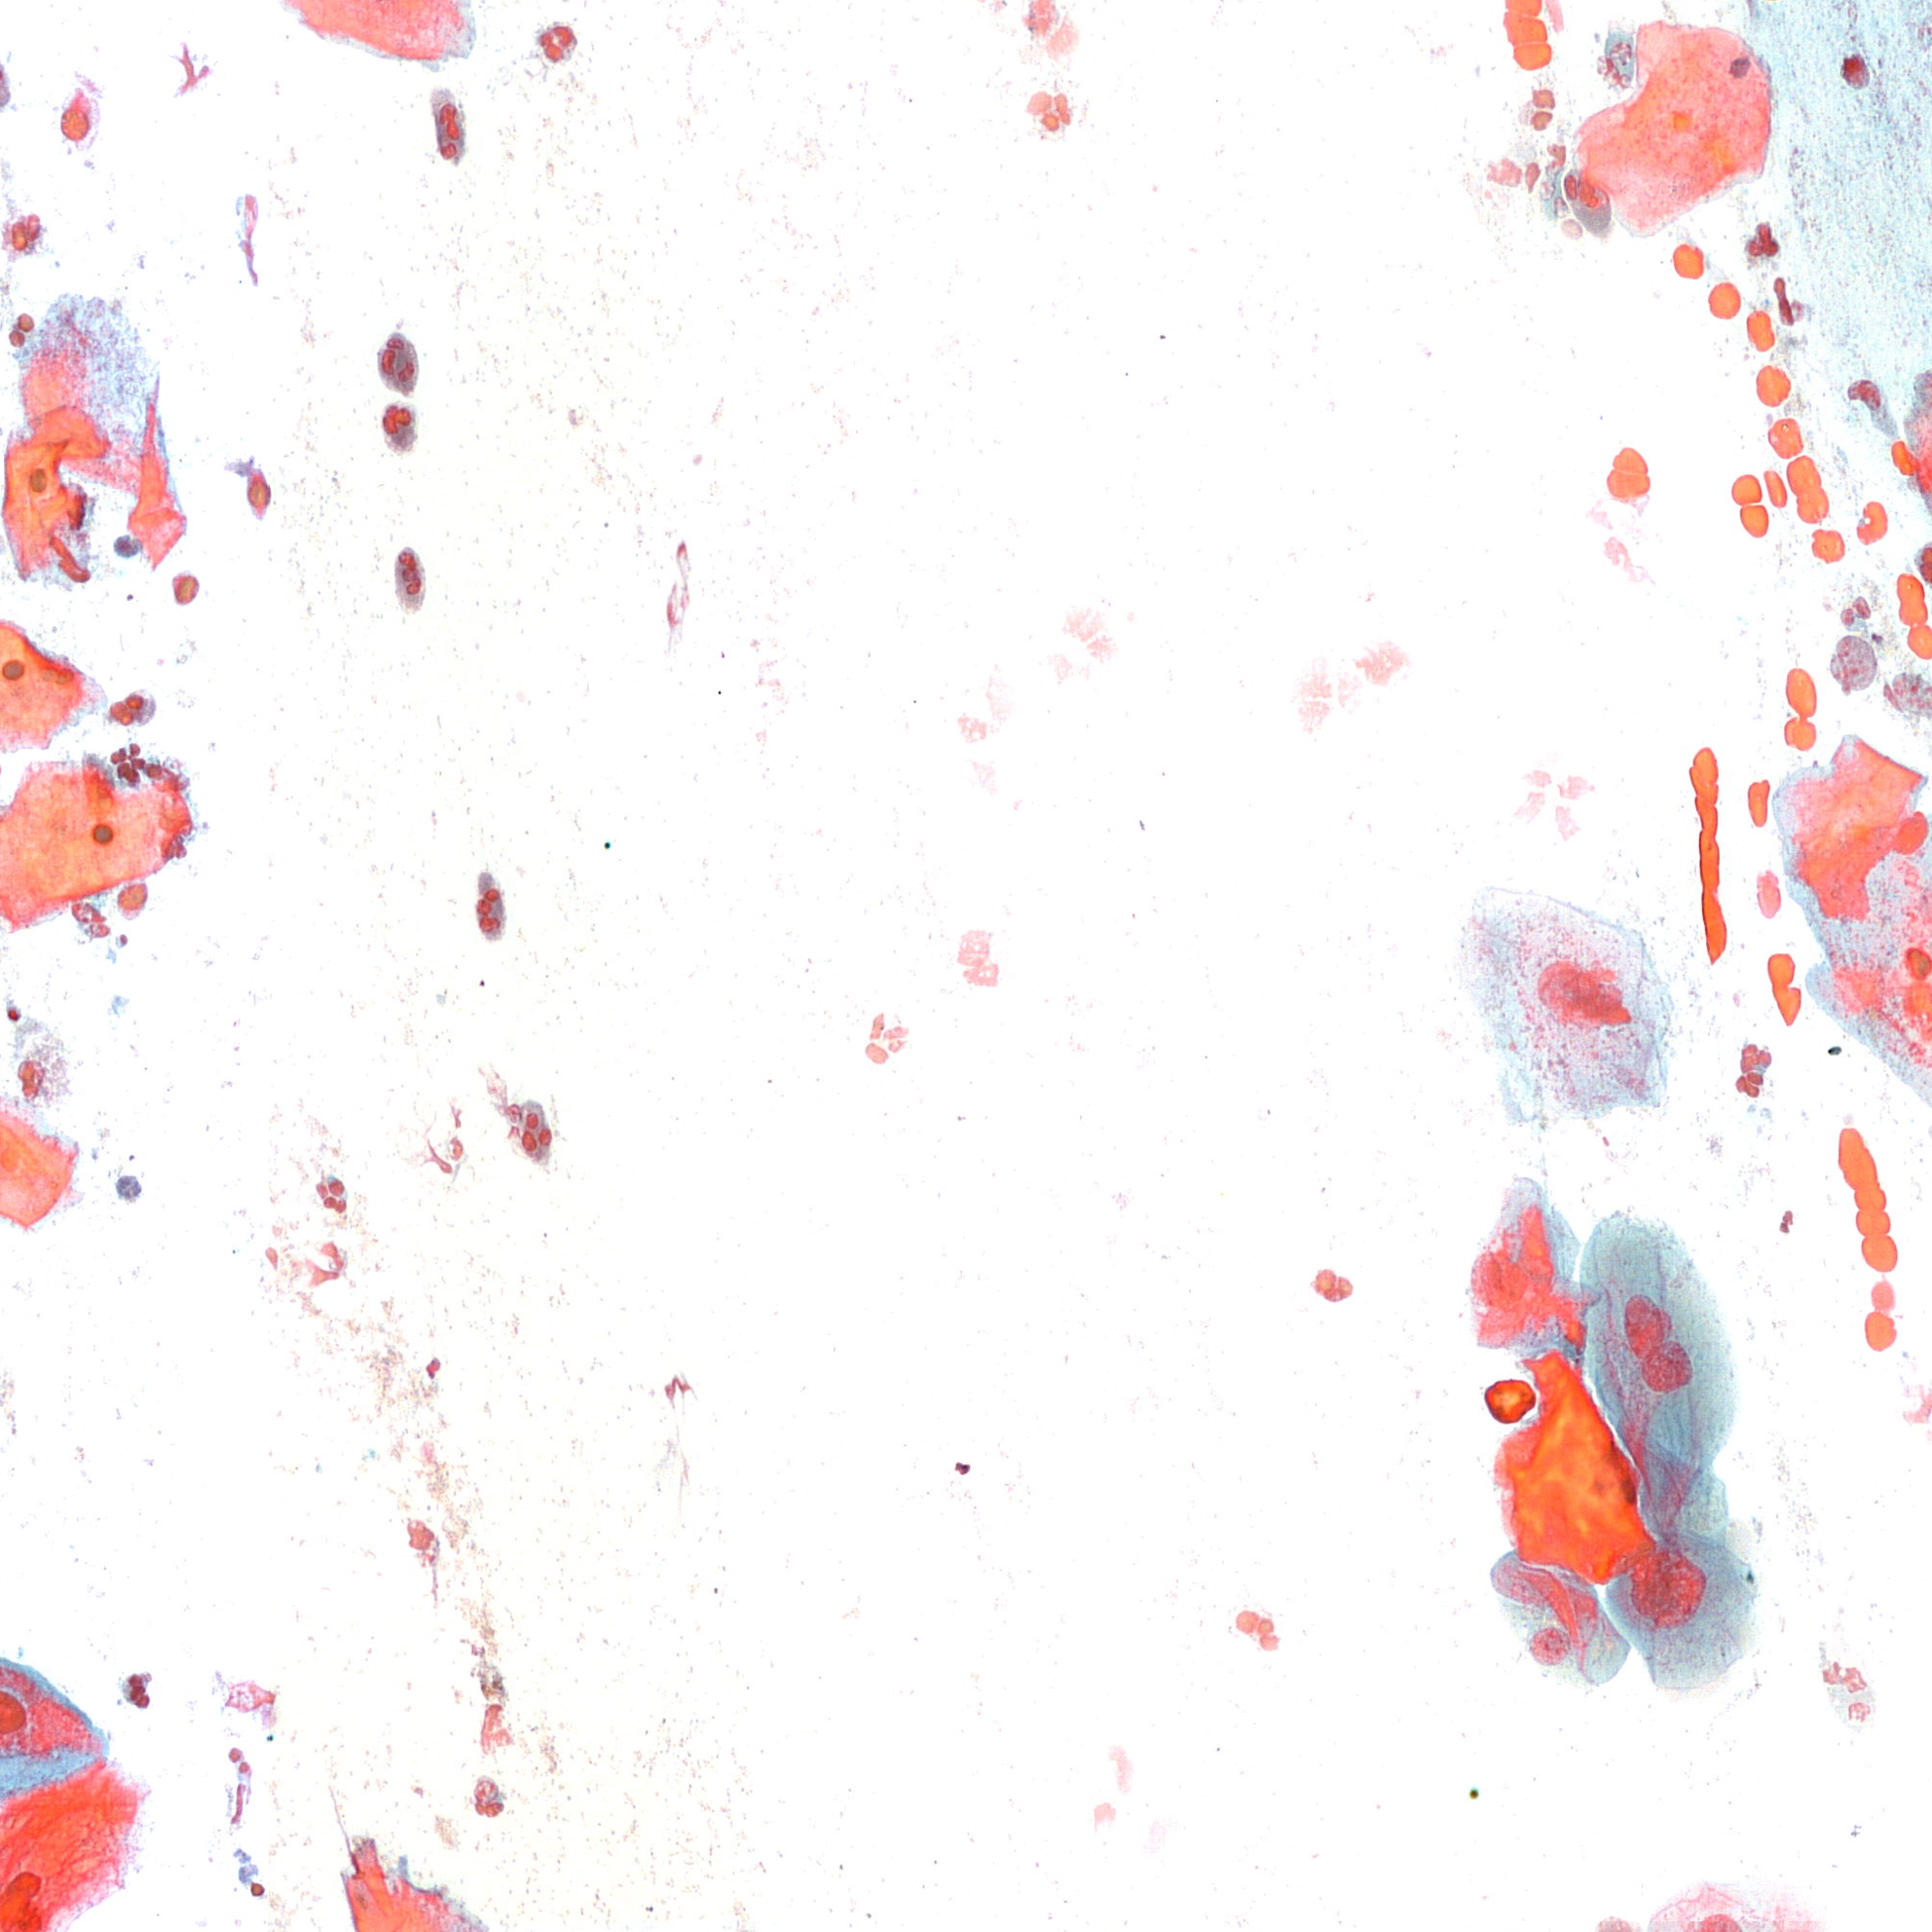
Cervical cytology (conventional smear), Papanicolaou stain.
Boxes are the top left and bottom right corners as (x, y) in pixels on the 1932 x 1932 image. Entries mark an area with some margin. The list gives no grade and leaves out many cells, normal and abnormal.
Not interpretable at (217, 0), (566, 147)
Epithelial cell abnormality at (1380, 1109), (1674, 1415)
Epithelial cell abnormality at (1408, 1270), (1835, 1748)